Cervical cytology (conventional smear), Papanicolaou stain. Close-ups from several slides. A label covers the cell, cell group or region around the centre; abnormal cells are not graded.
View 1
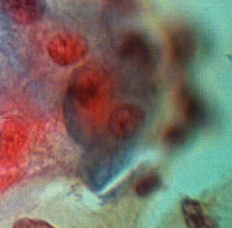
Not suitable for evaluation.
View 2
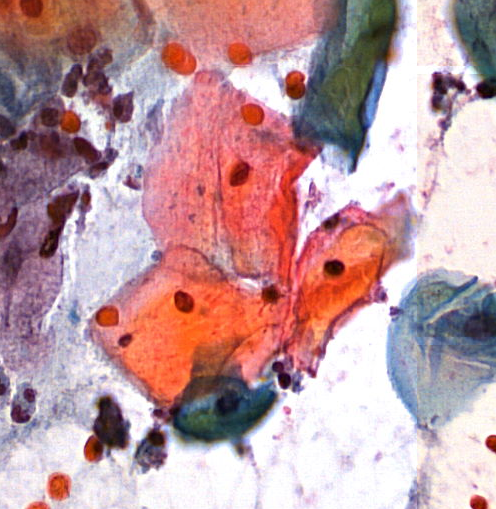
Read as normal, NILM.
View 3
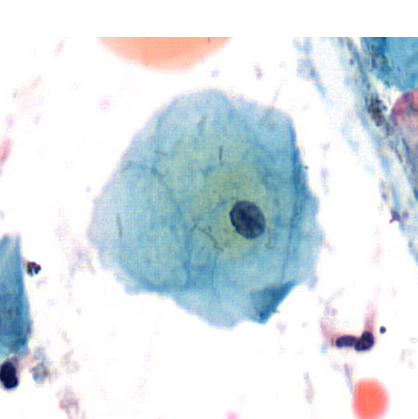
Seen here: normal, NILM.